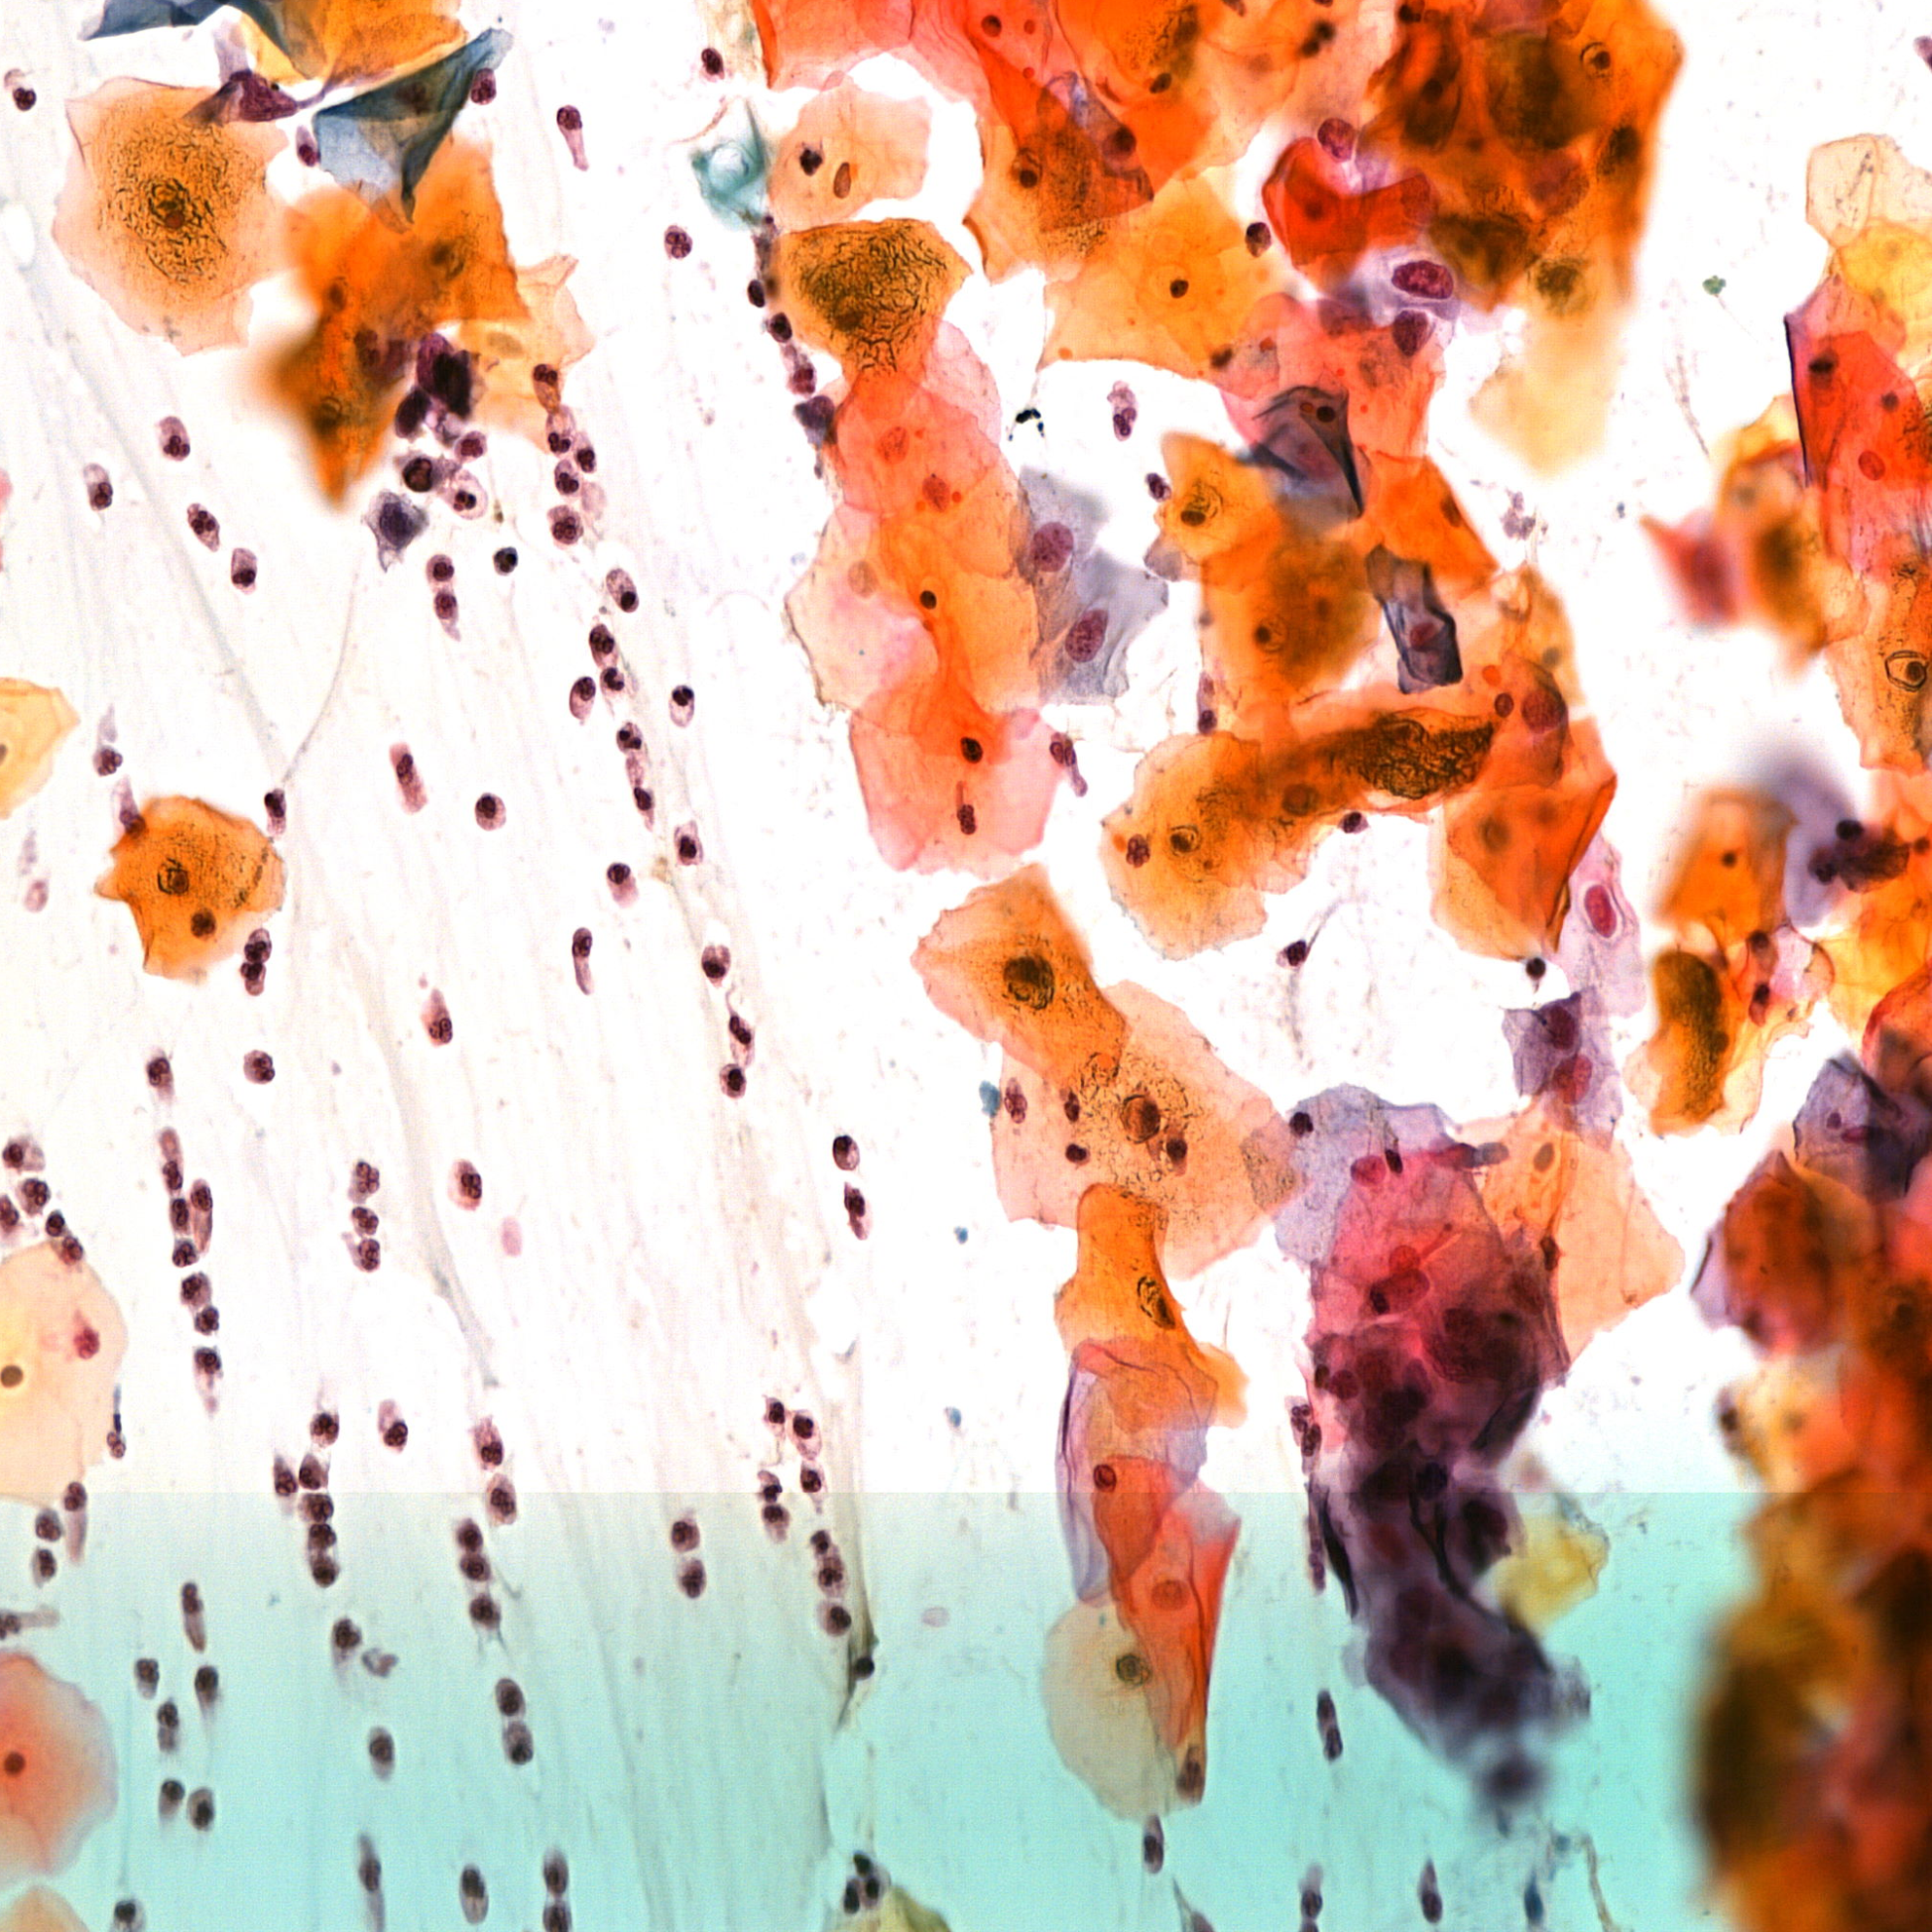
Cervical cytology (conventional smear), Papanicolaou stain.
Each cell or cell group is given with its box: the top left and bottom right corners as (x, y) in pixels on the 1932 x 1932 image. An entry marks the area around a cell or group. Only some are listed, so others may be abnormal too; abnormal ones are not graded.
1. Negative for intraepithelial lesion or malignancy (NILM): (1276, 474), (1559, 787)